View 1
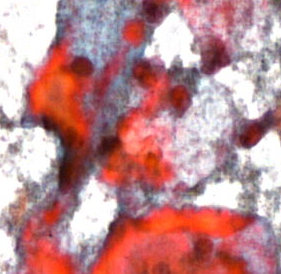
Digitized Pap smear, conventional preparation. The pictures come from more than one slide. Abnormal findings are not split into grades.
Seen here: not interpretable.
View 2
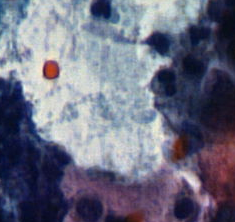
Interpretation: not interpretable.
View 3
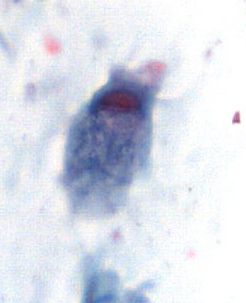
Normal, NILM.
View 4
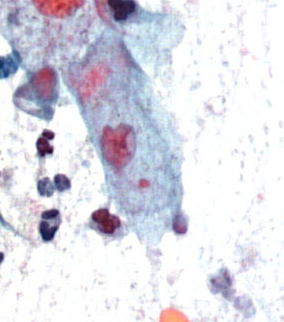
Read as not interpretable.